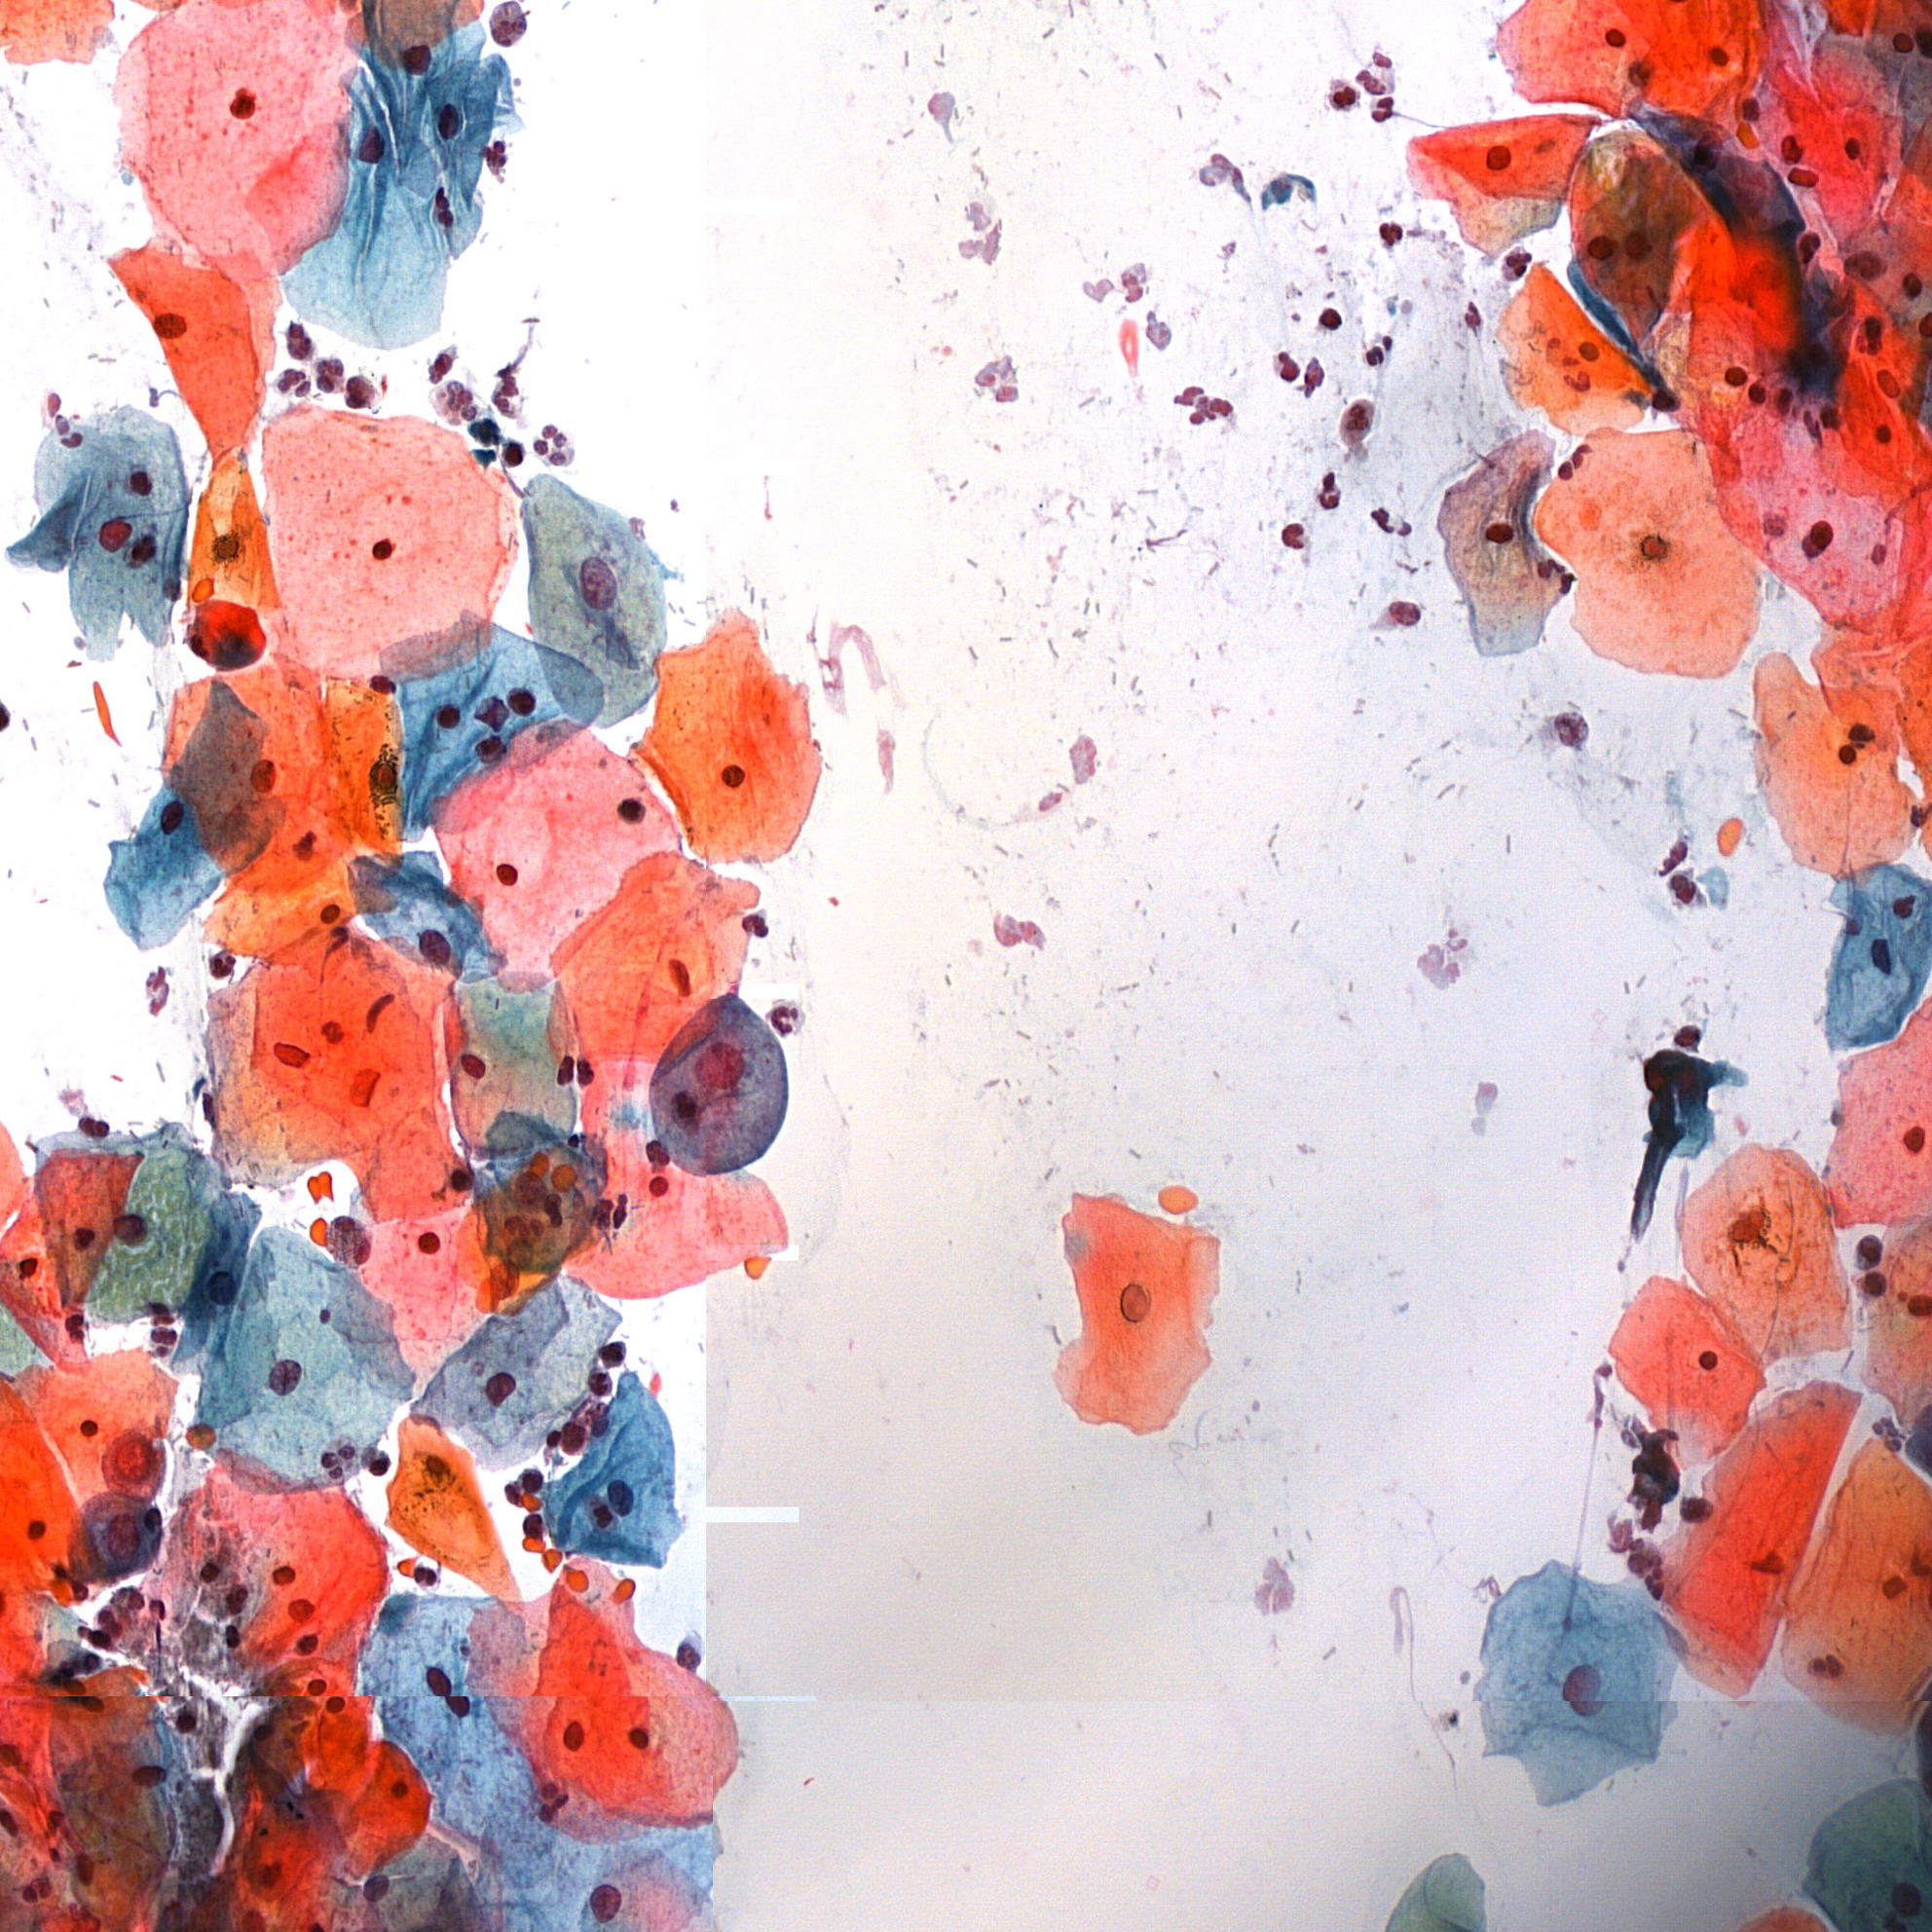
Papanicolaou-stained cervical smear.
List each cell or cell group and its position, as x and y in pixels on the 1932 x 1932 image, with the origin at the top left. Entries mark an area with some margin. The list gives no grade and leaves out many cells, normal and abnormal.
1. Normal cells (NILM): x=1828, y=505
2. Normal cells (NILM): x=120, y=522
3. Normal cells (NILM): x=1504, y=544
4. Normal cells (NILM): x=192, y=820
5. Normal cells (NILM): x=404, y=915
6. Normal cells (NILM): x=1881, y=948
7. Normal cells (NILM): x=246, y=1319